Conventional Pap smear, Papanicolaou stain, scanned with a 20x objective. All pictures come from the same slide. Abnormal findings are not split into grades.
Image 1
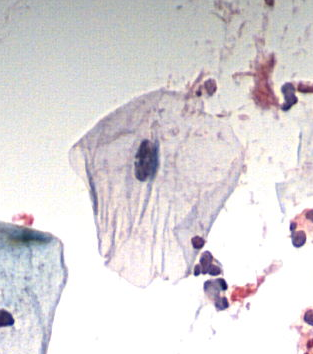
Read as no epithelial abnormality (NILM).
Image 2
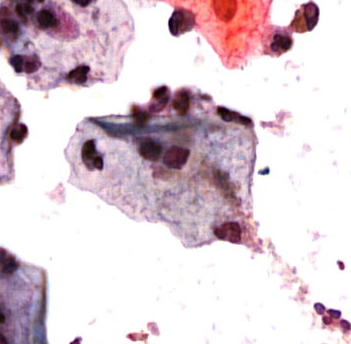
Seen here: no epithelial abnormality (NILM).
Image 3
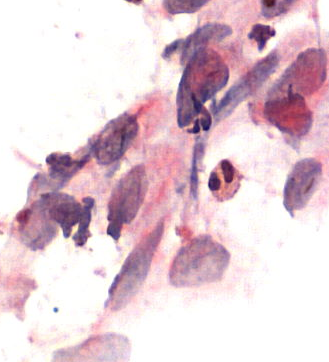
Seen here: epithelial cell abnormality.